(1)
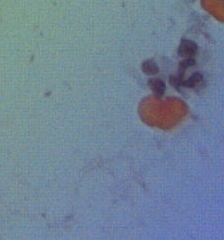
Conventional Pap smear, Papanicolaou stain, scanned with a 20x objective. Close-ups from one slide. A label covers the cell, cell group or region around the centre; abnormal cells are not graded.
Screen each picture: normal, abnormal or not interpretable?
Read as unsuitable for assessment.
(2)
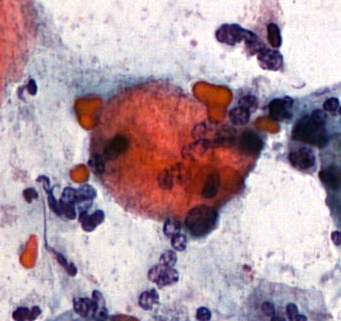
Read as negative for intraepithelial lesion or malignancy (NILM).
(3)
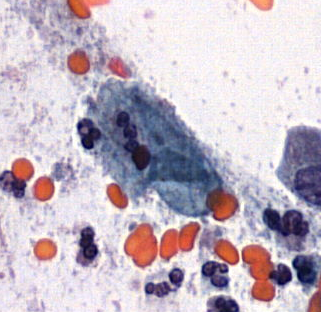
Interpretation: unsuitable for assessment.